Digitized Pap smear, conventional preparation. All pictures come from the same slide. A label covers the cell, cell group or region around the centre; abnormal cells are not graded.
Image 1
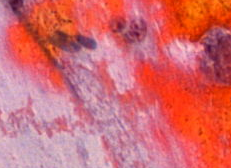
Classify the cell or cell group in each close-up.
Classified as unsuitable for assessment.
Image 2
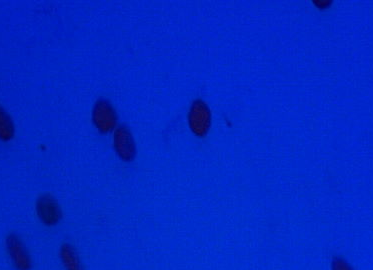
Classified as unsuitable for assessment.
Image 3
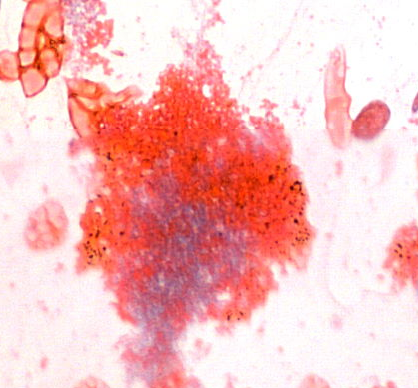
Seen here: unsuitable for assessment.
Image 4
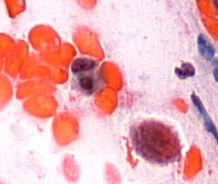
Unsuitable for assessment.
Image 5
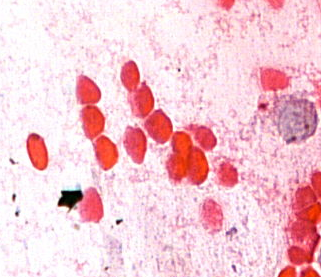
Interpretation: unsuitable for assessment.
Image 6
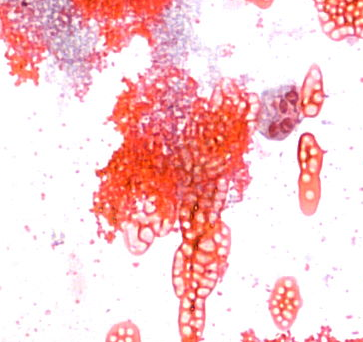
Interpretation: unsuitable for assessment.
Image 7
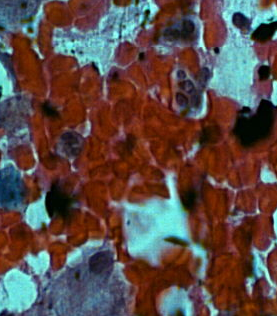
Seen here: unsuitable for assessment.
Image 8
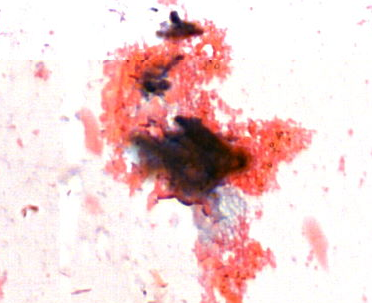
Unsuitable for assessment.